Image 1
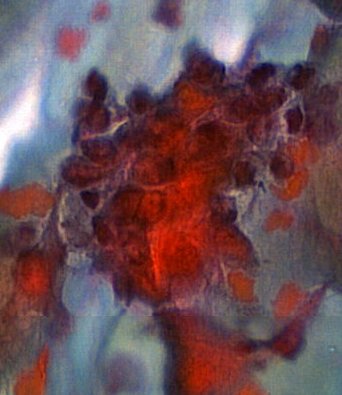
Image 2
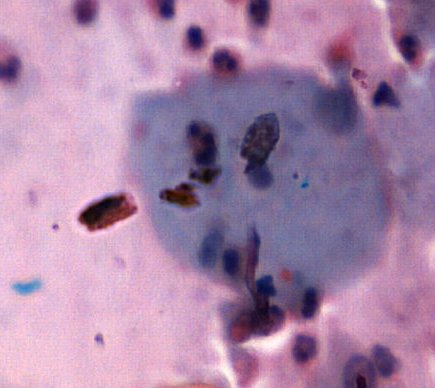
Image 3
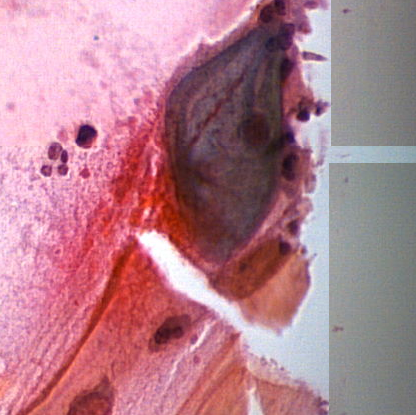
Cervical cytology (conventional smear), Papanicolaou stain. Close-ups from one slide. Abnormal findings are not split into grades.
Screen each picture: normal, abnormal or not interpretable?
Image 1: no epithelial abnormality (NILM)
Image 2: no epithelial abnormality (NILM)
Image 3: no epithelial abnormality (NILM)